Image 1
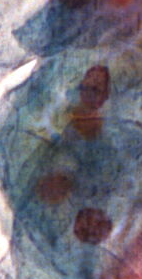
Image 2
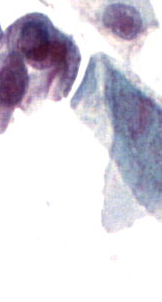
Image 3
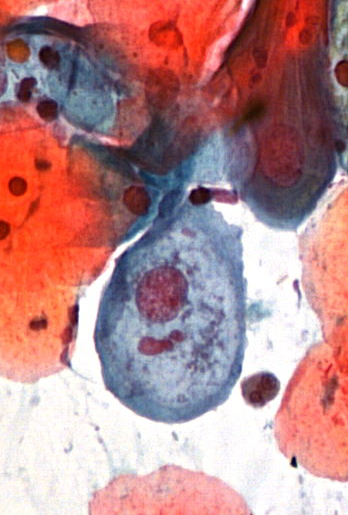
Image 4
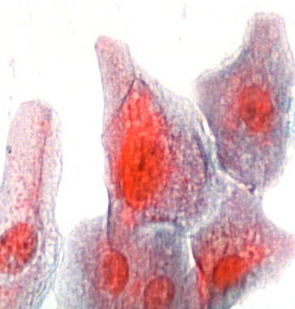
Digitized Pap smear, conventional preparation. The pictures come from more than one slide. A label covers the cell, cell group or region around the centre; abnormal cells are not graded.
Image 1: no epithelial abnormality (NILM)
Image 2: epithelial cell abnormality
Image 3: epithelial cell abnormality
Image 4: epithelial cell abnormality